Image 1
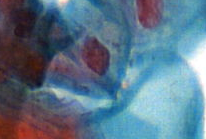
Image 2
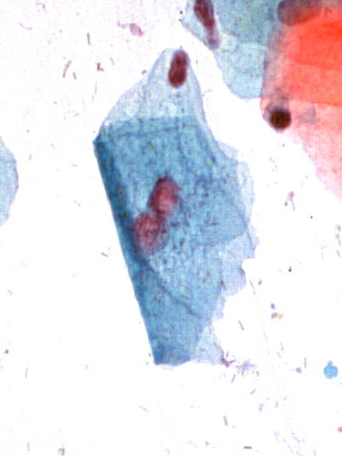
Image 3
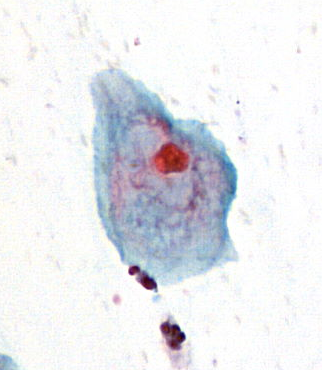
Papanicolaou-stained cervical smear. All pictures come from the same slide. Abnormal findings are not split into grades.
Image 1: no epithelial abnormality (NILM)
Image 2: no epithelial abnormality (NILM)
Image 3: no epithelial abnormality (NILM)